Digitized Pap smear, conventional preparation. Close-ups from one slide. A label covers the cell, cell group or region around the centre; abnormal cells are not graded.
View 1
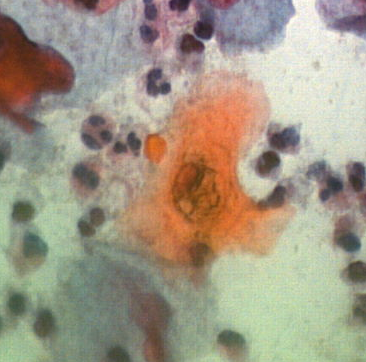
{"screening_result": "not interpretable"}
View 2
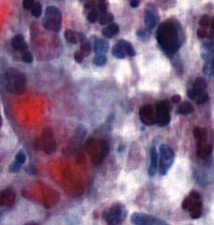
{"screening_result": "not interpretable"}
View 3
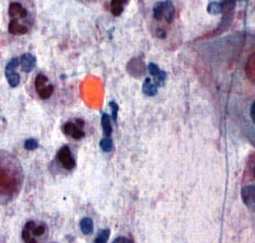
{"screening_result": "not interpretable"}
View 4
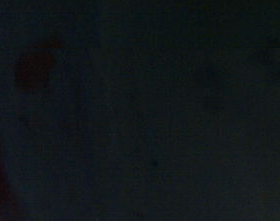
{"screening_result": "not interpretable"}
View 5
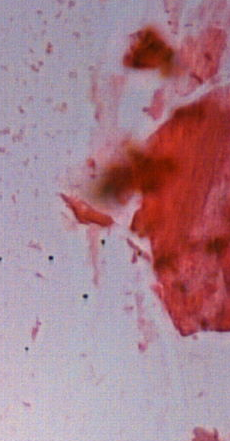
{"screening_result": "not interpretable"}
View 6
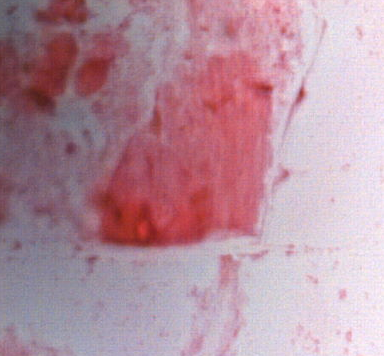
{"screening_result": "not interpretable"}